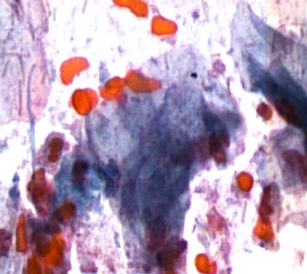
Digitized Pap smear, conventional preparation.
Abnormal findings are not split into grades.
Classified as not suitable for evaluation.